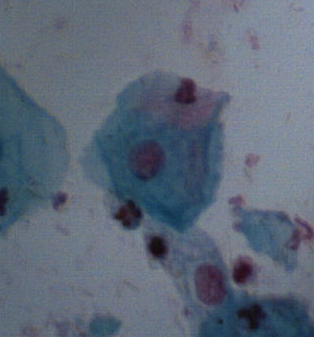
Conventional Pap smear, Papanicolaou stain, scanned with a 20x objective.
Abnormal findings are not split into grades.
Seen here: normal cells (NILM).